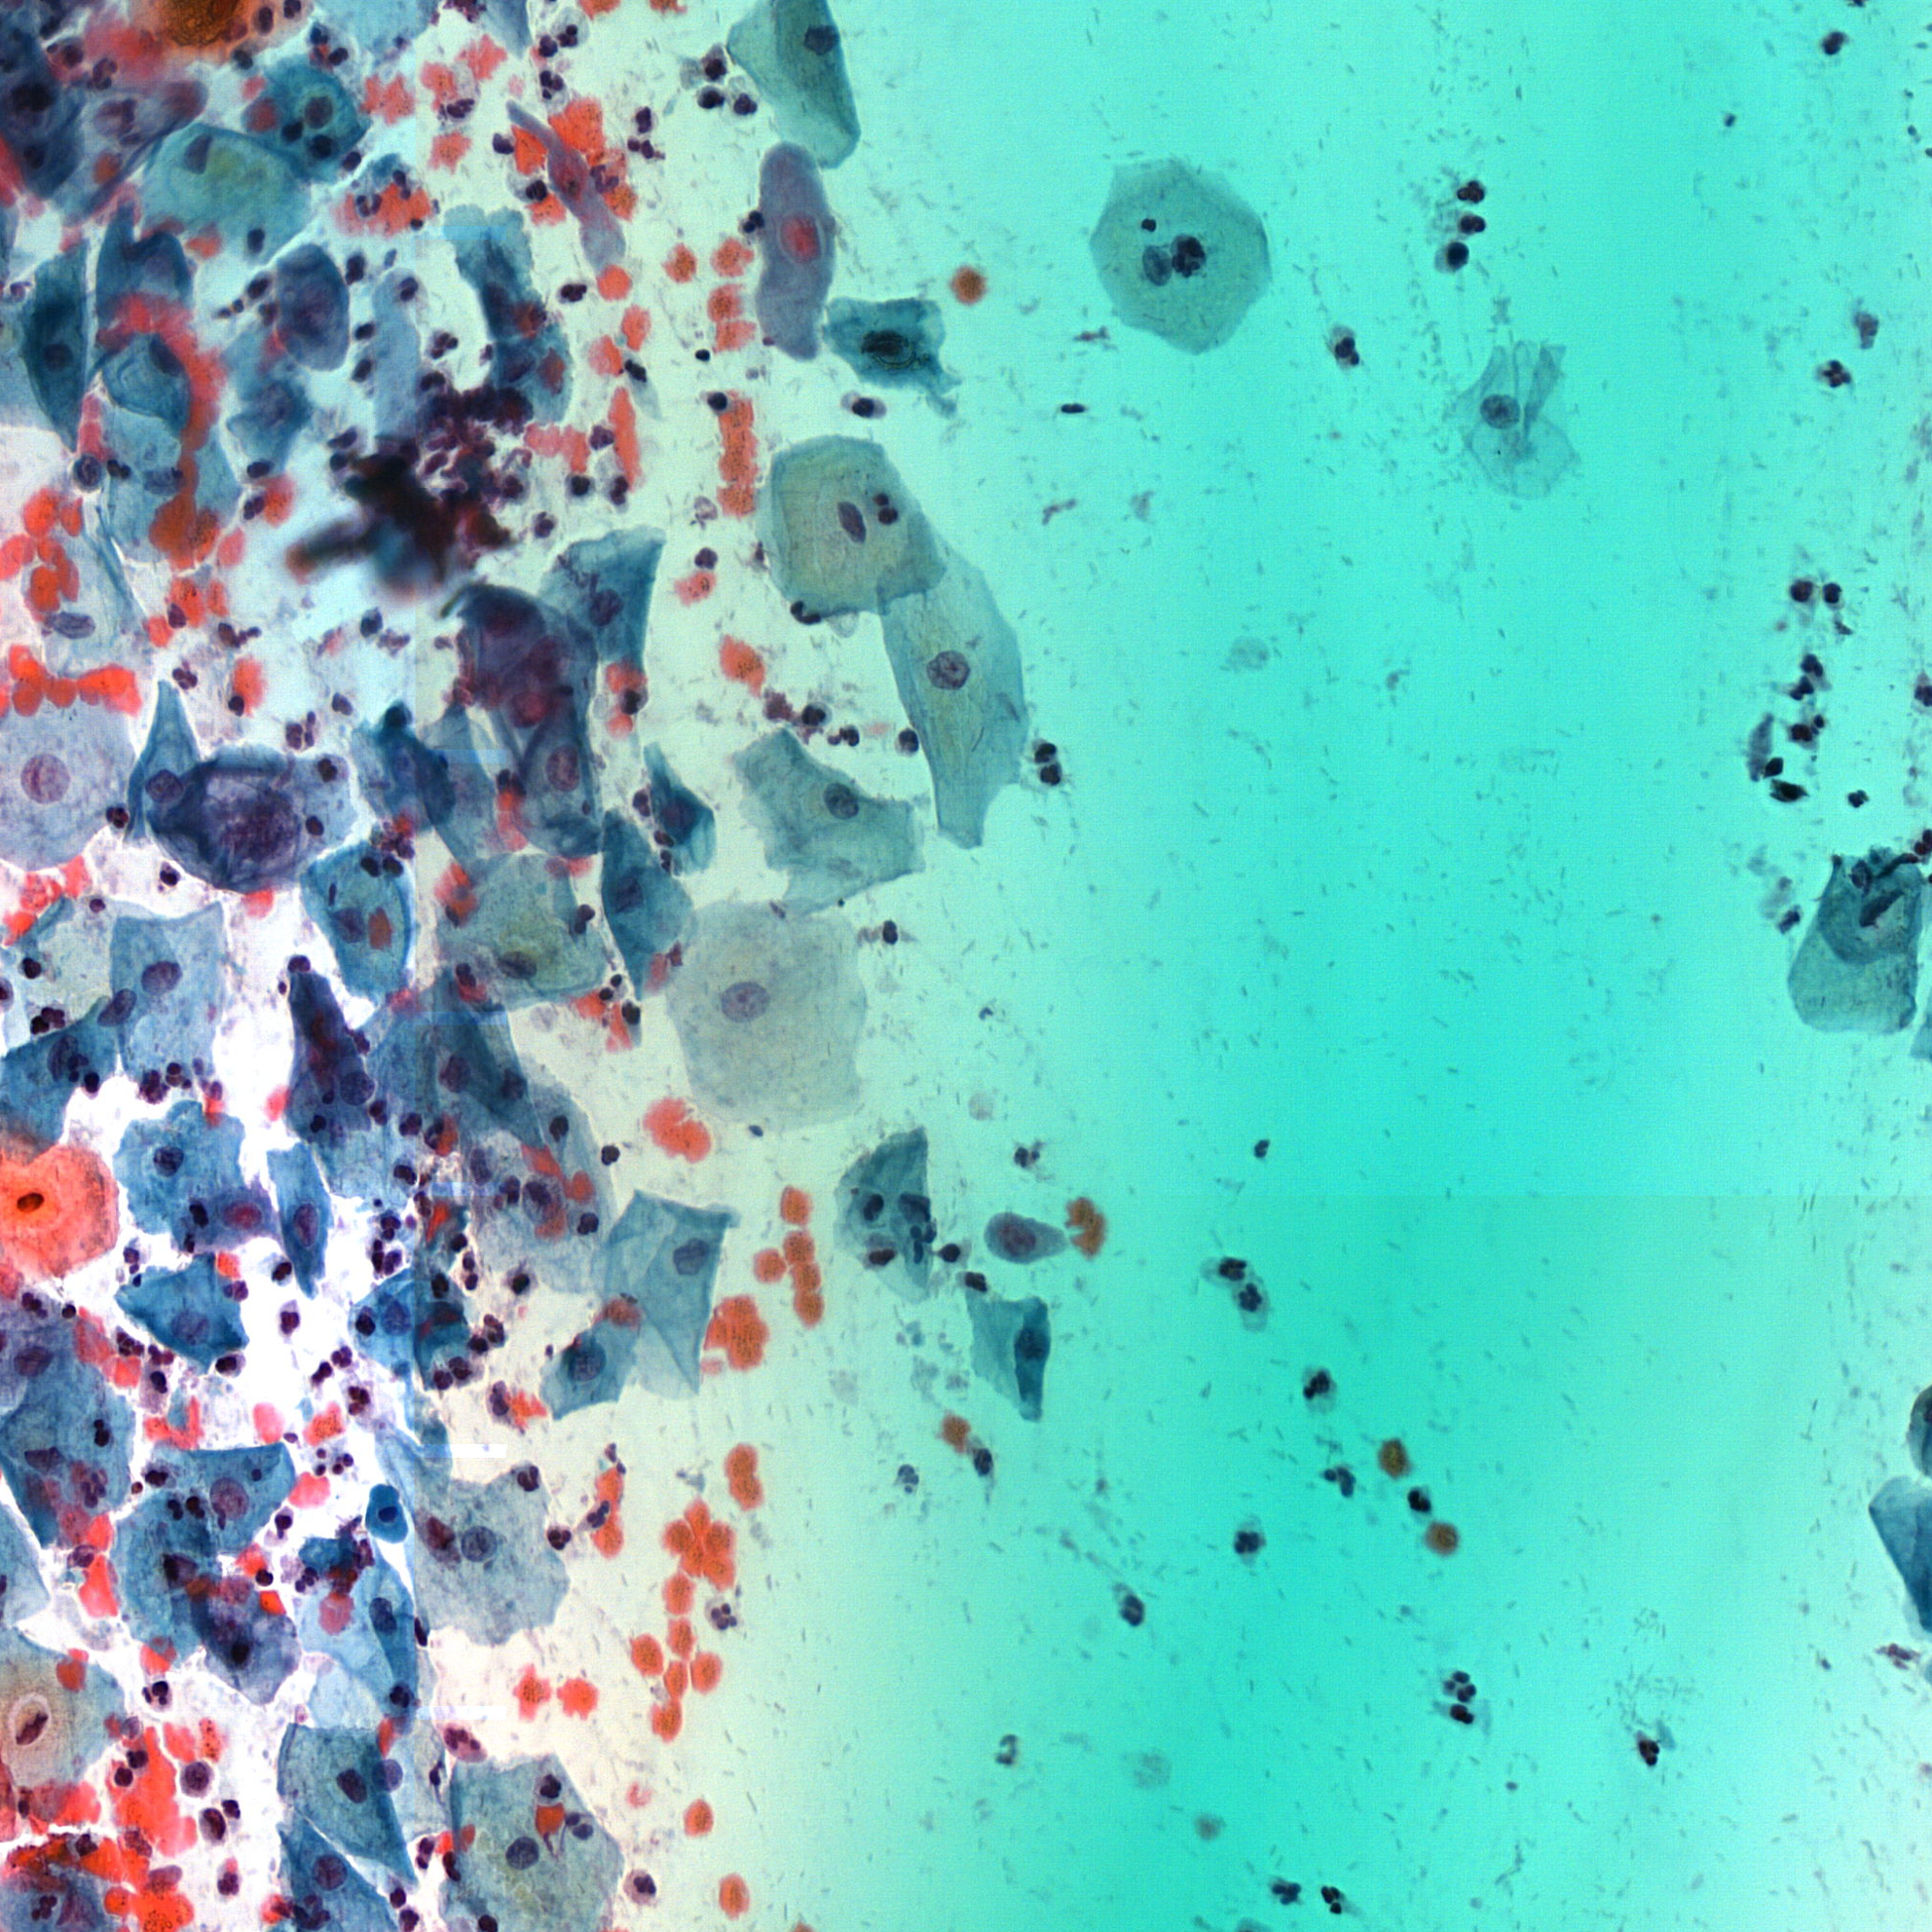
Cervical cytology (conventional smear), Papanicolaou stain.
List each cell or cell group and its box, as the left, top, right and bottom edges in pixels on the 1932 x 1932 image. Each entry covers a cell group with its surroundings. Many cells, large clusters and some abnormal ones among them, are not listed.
Normal cells (NILM) at left=681, top=191, right=908, bottom=418
Normal cells (NILM) at left=27, top=1014, right=353, bottom=1337
Normal cells (NILM) at left=761, top=1061, right=1071, bottom=1358
Abnormal cells (epithelial cell abnormality) at left=266, top=1174, right=570, bottom=1473